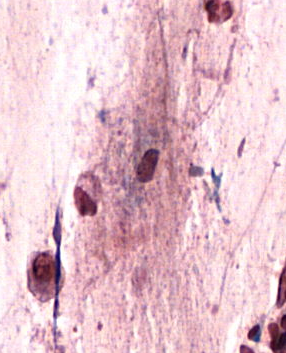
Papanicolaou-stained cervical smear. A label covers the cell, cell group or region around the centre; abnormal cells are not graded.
{"screening_result": "not interpretable"}